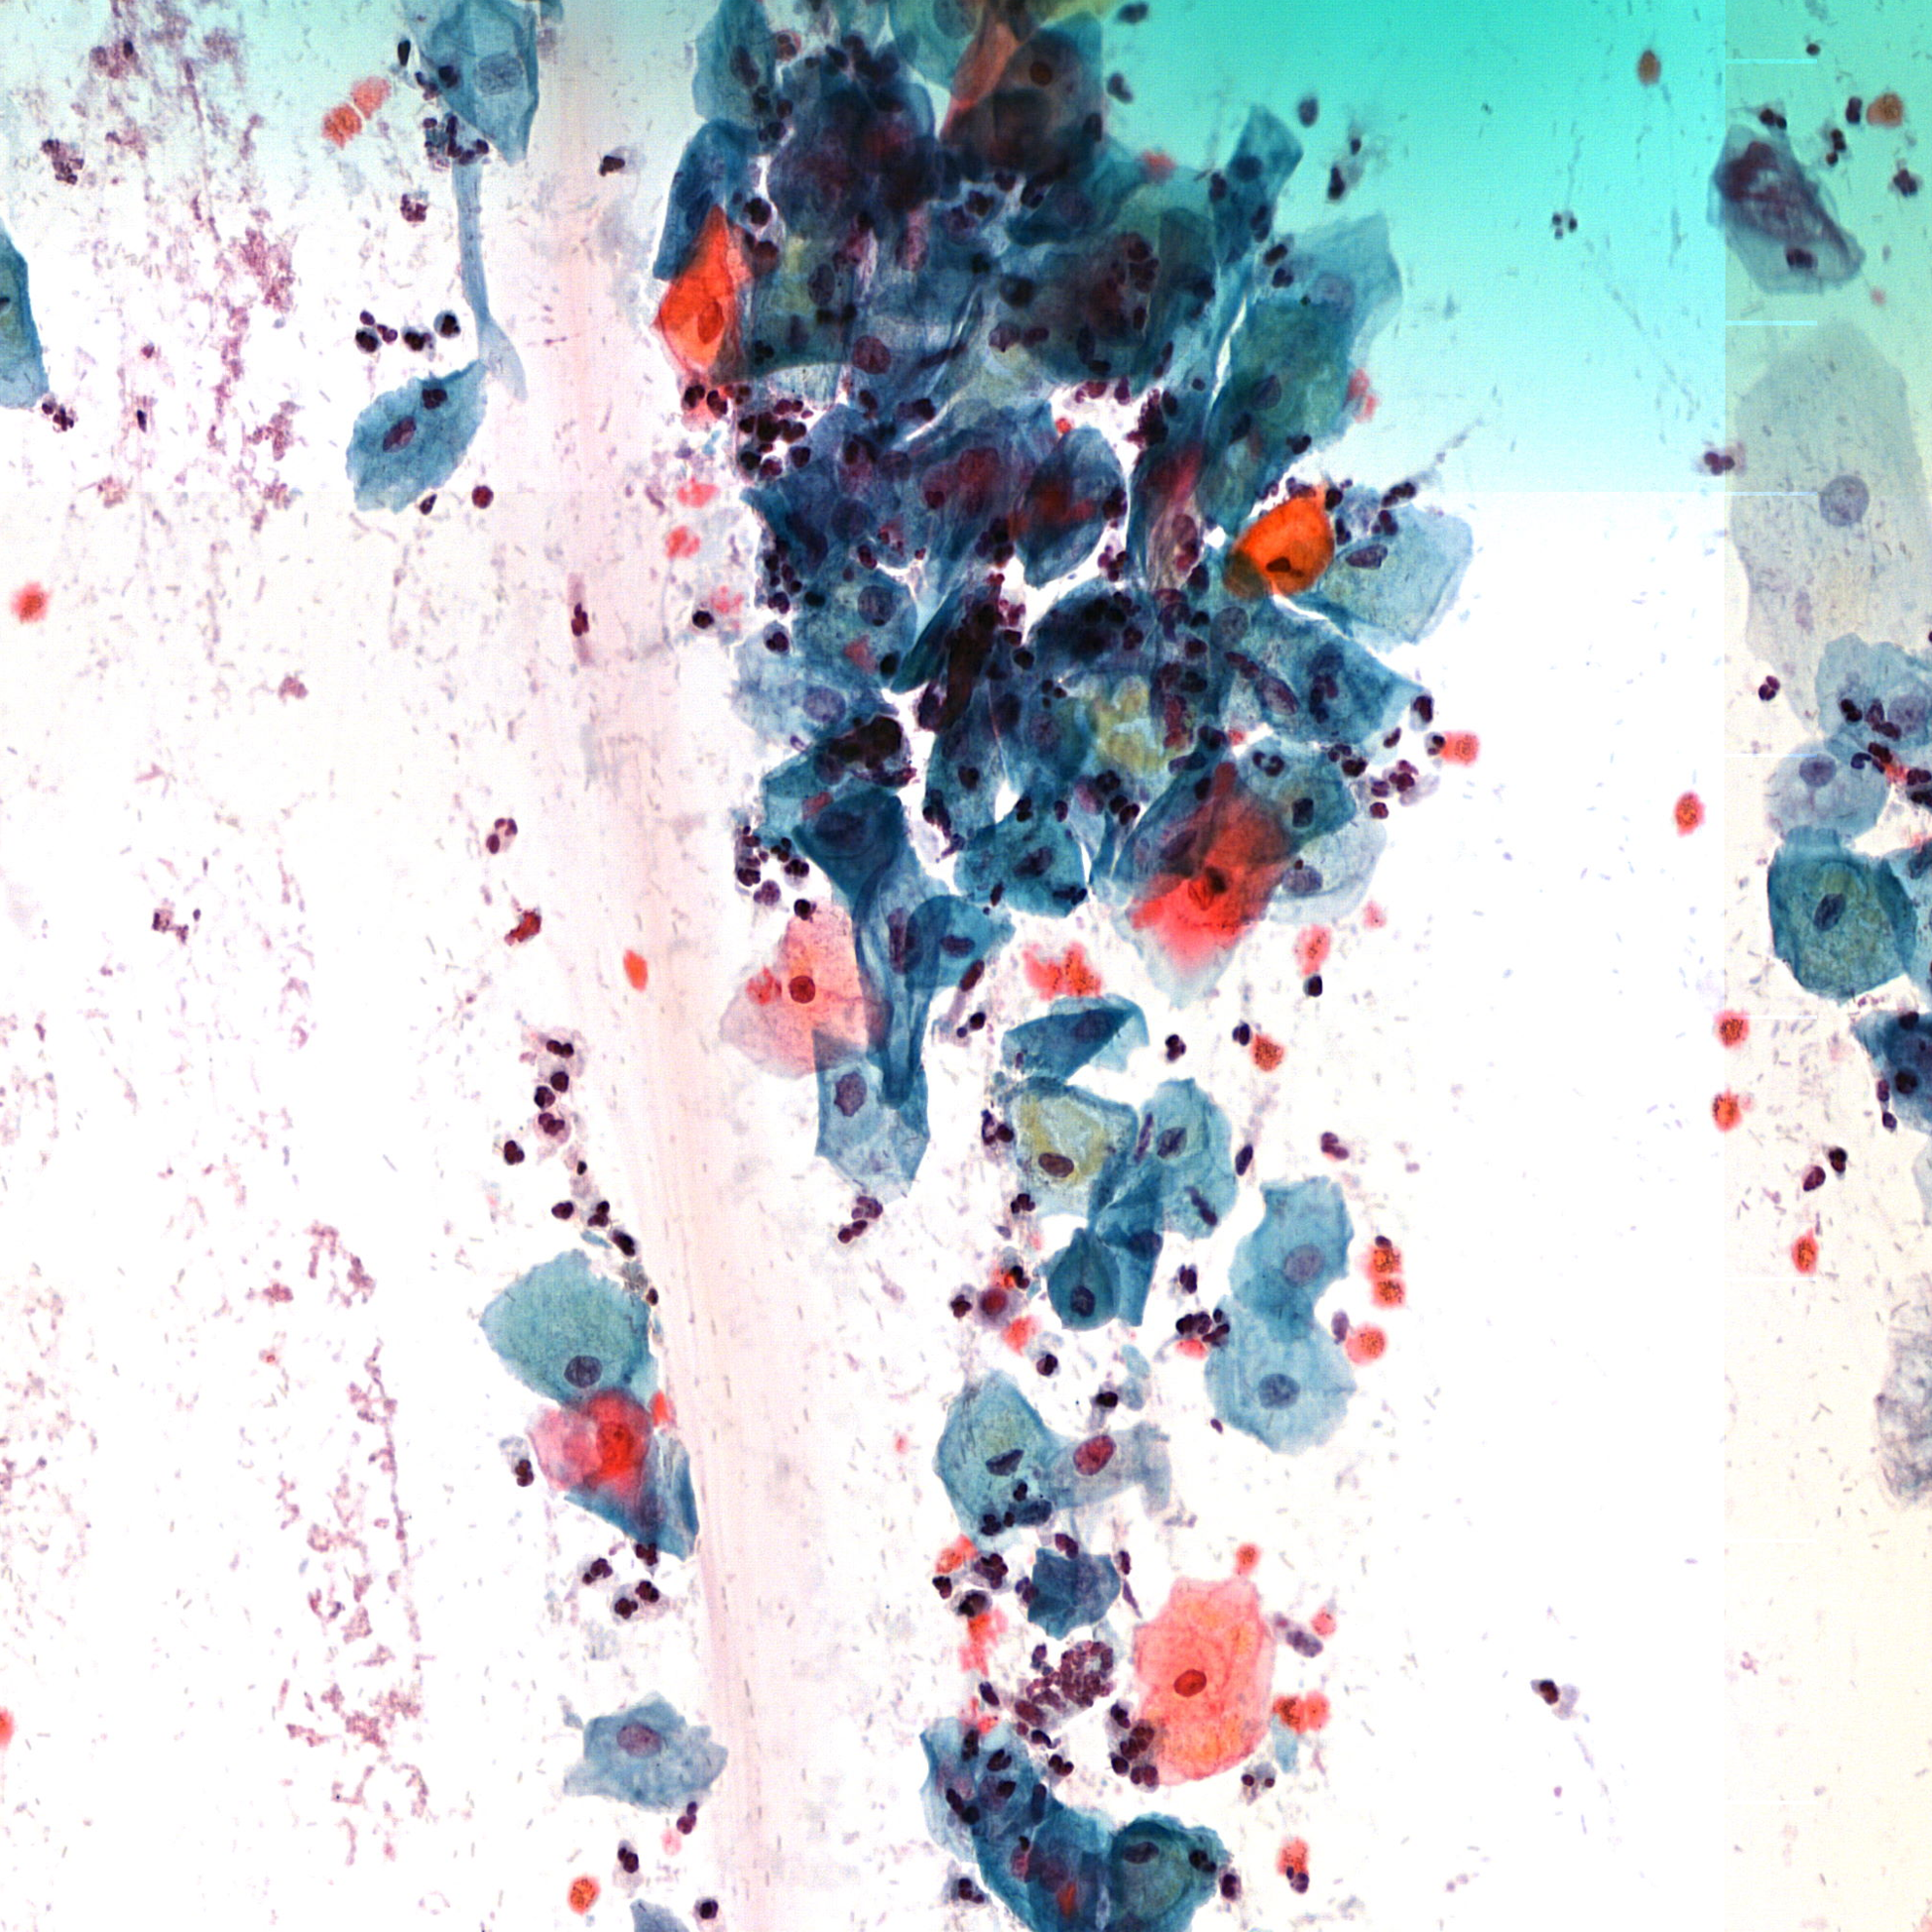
Conventional Pap smear, Papanicolaou stain, scanned with a 20x objective.
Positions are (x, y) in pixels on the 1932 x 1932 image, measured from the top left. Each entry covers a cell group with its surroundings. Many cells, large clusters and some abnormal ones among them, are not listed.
- (468, 73): normal cells (NILM)
- (1483, 139): normal cells (NILM)
- (1266, 408): normal cells (NILM)
- (418, 435): normal cells (NILM)
- (1019, 443): abnormal cells (epithelial cell abnormality)
- (1356, 695): abnormal cells (epithelial cell abnormality)
- (1268, 829): normal cells (NILM)
- (1276, 1315): normal cells (NILM)
- (1036, 1455): normal cells (NILM)
- (649, 1757): normal cells (NILM)
- (1078, 1791): normal cells (NILM)